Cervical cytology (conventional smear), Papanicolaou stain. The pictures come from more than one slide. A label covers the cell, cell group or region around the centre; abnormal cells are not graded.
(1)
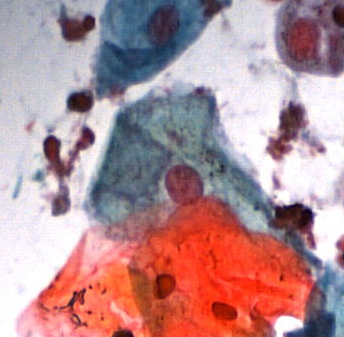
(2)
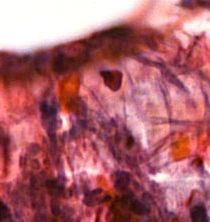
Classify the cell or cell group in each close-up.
Image 1: normal cells (NILM)
Image 2: not interpretable